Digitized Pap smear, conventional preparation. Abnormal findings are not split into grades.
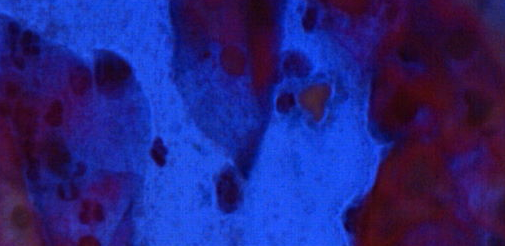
Seen here: not suitable for evaluation.